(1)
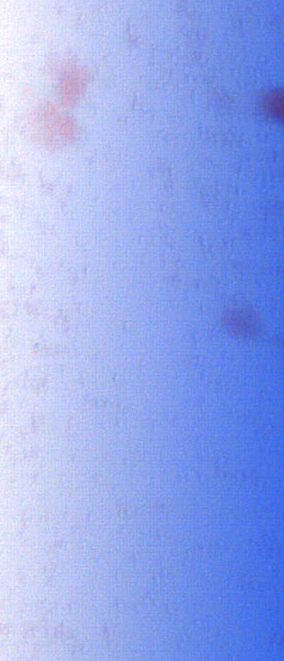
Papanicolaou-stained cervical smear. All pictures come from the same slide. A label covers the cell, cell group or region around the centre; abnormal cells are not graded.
{"screening_result": "not interpretable"}
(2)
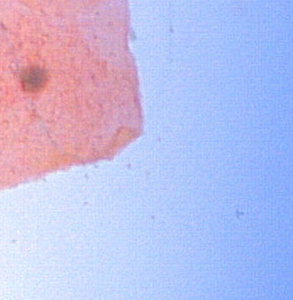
{"screening_result": "not interpretable"}
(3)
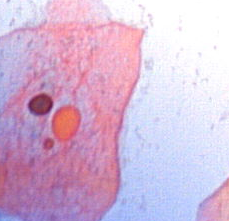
{"screening_result": "not interpretable"}
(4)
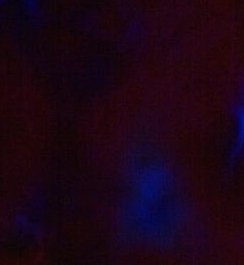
{"screening_result": "not interpretable"}